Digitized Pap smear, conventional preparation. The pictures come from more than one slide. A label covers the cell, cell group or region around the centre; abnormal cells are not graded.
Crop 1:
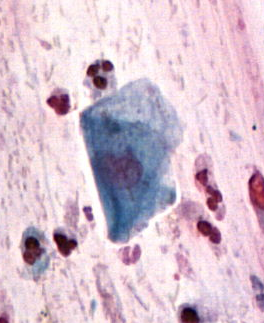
Classified as normal, NILM.
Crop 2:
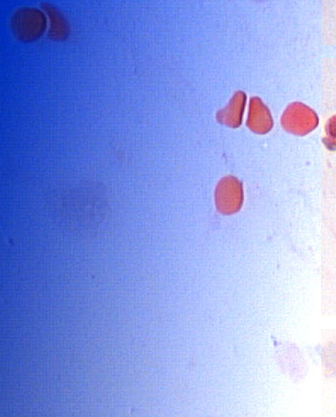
Classified as not interpretable.
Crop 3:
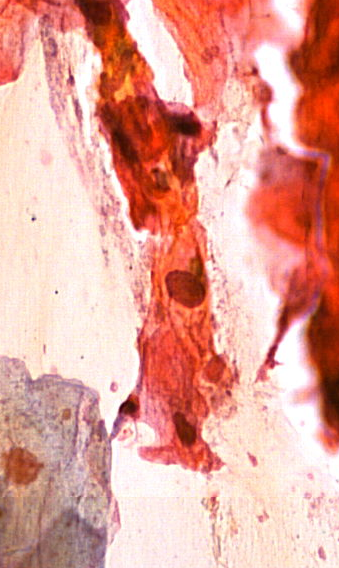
Classified as normal, NILM.
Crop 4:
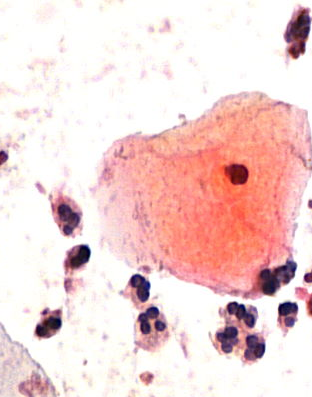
Read as normal, NILM.
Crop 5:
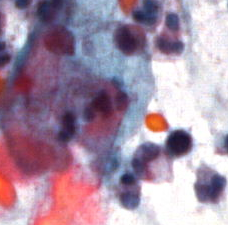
Interpretation: abnormal epithelial cells.